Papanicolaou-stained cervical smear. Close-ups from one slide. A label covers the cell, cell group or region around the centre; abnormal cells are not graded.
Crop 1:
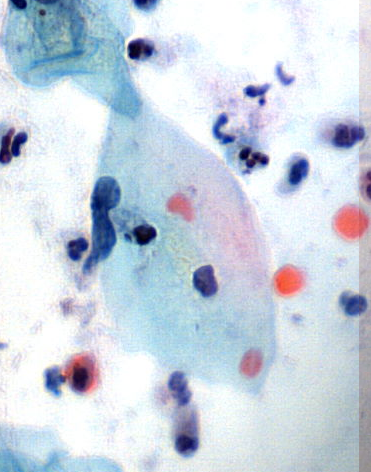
Classified as normal, NILM.
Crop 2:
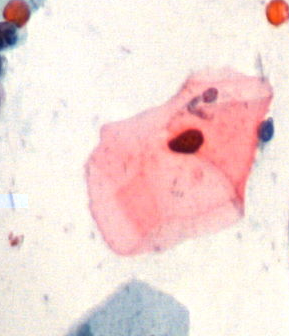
Seen here: normal, NILM.
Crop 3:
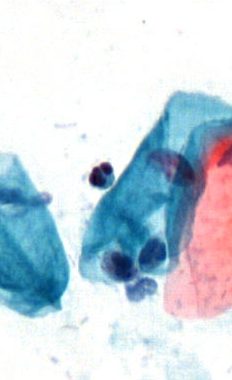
Classified as normal, NILM.
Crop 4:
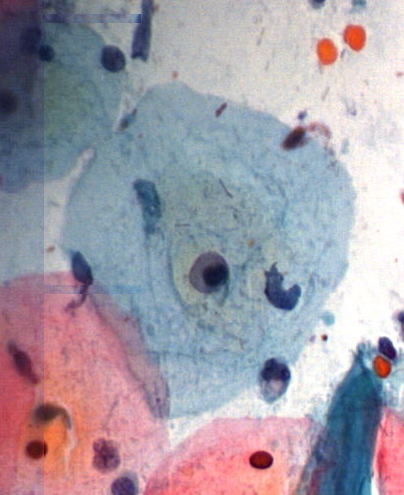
Read as normal, NILM.
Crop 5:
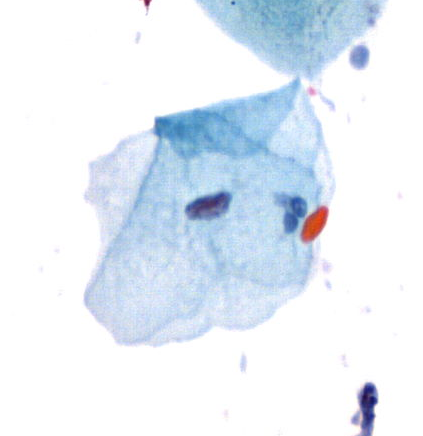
Read as normal, NILM.
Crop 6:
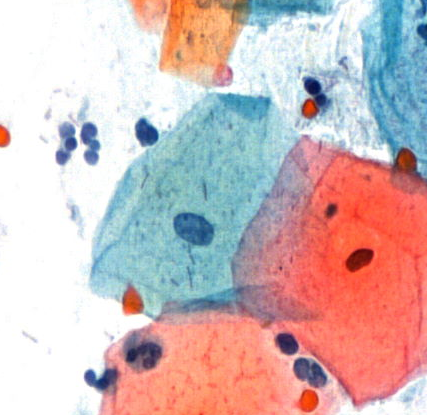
Classified as normal, NILM.